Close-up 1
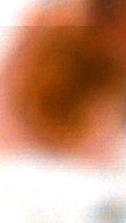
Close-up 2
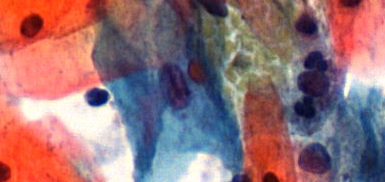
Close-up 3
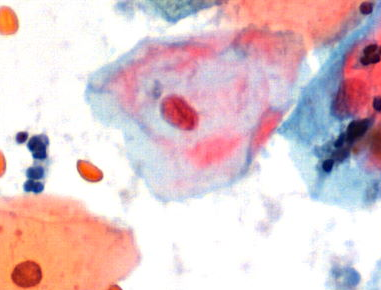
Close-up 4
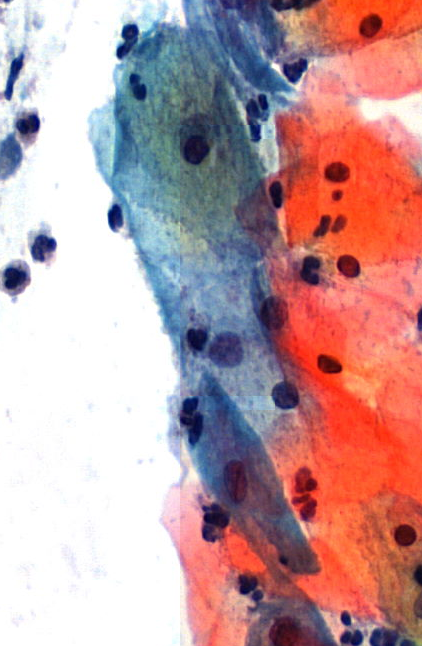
Cervical cytology (conventional smear), Papanicolaou stain.
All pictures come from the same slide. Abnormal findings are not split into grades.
Close-up 1: not interpretable
Close-up 2: no epithelial abnormality (NILM)
Close-up 3: no epithelial abnormality (NILM)
Close-up 4: no epithelial abnormality (NILM)